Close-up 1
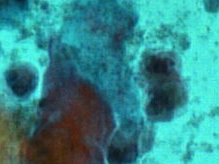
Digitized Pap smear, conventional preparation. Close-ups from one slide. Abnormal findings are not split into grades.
{"screening_result": "not interpretable"}
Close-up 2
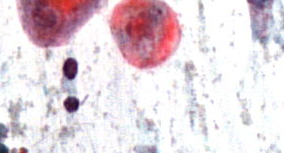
{"screening_result": "not interpretable"}
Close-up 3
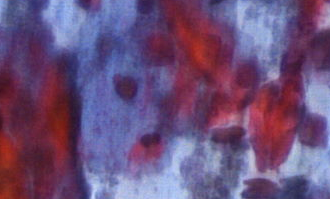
{"screening_result": "normal cells (NILM)"}
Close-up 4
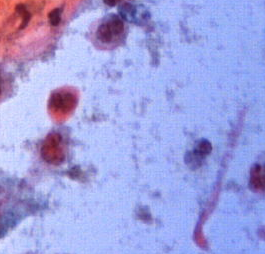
{"screening_result": "not interpretable"}
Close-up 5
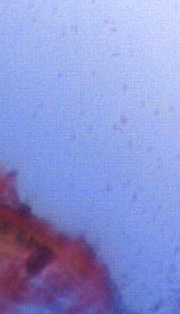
{"screening_result": "not interpretable"}
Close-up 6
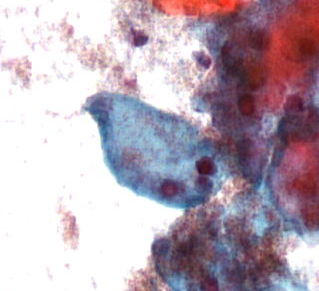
{"screening_result": "normal cells (NILM)"}
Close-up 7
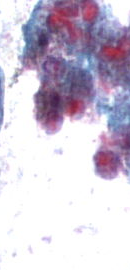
{"screening_result": "not interpretable"}
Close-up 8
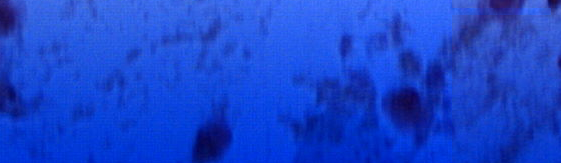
{"screening_result": "not interpretable"}